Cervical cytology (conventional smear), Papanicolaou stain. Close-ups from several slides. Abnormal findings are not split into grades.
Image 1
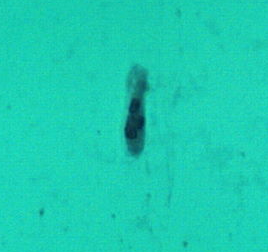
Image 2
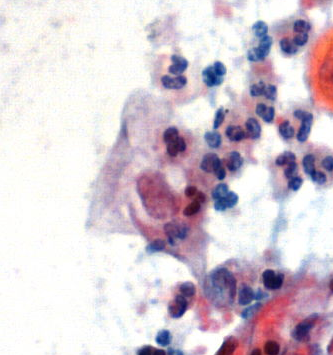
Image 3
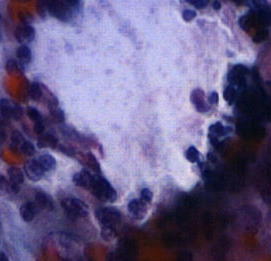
Image 1: unsuitable for assessment
Image 2: epithelial cell abnormality
Image 3: unsuitable for assessment